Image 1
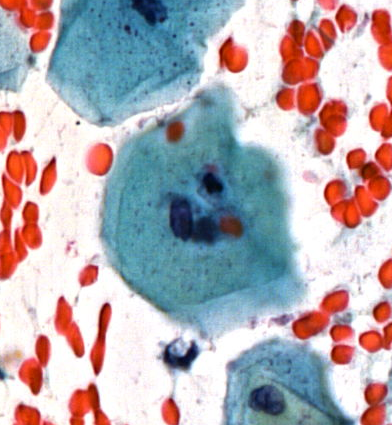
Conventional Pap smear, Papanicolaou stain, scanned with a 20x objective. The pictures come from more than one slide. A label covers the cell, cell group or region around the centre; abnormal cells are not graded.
Classified as abnormal cells (epithelial cell abnormality).
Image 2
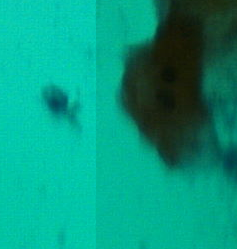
Not interpretable.
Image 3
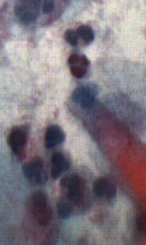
Classified as not interpretable.
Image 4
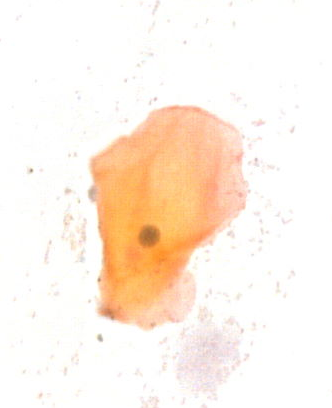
Read as no epithelial abnormality (NILM).
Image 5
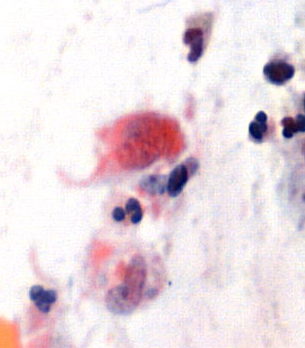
Interpretation: not interpretable.
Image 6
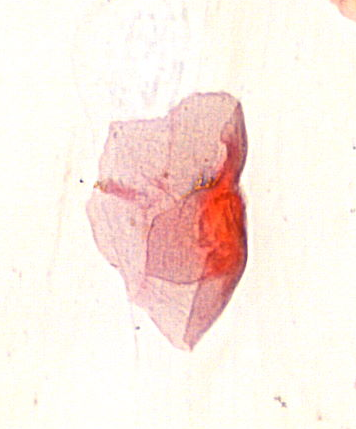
Interpretation: not interpretable.